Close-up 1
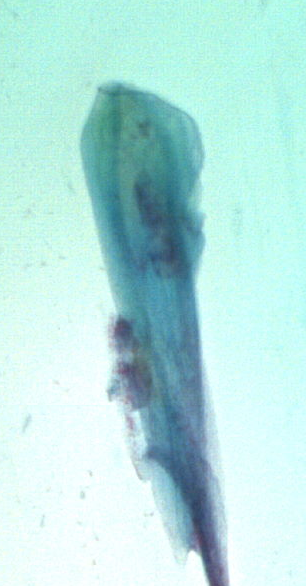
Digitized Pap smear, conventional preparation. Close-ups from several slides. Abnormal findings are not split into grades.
Interpretation: abnormal cells (epithelial cell abnormality).
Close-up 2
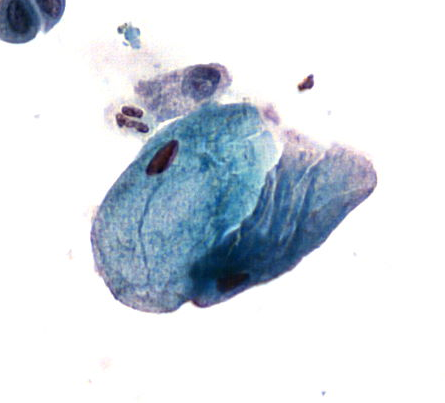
Classified as negative for intraepithelial lesion or malignancy (NILM).
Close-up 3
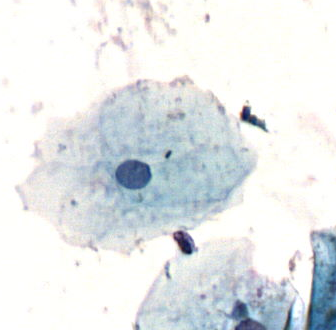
Negative for intraepithelial lesion or malignancy (NILM).
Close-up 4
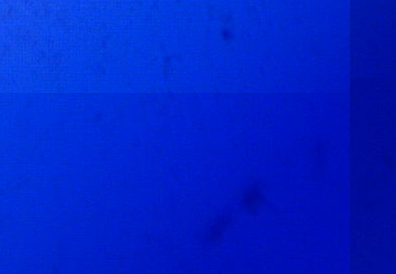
Classified as not suitable for evaluation.
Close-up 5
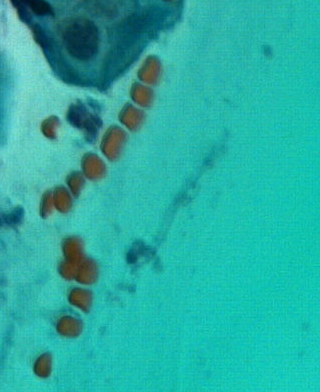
Interpretation: negative for intraepithelial lesion or malignancy (NILM).
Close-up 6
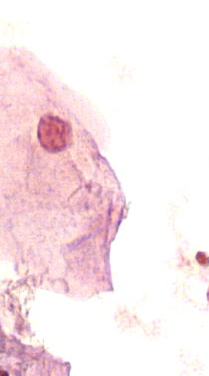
Interpretation: negative for intraepithelial lesion or malignancy (NILM).